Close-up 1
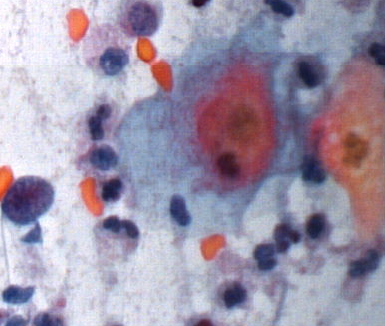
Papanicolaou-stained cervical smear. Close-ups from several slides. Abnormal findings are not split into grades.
Seen here: not suitable for evaluation.
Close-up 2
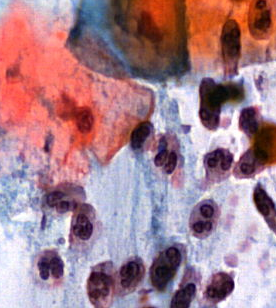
Normal, NILM.
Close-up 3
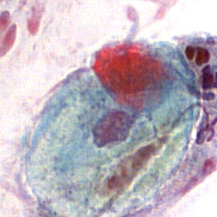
Normal, NILM.
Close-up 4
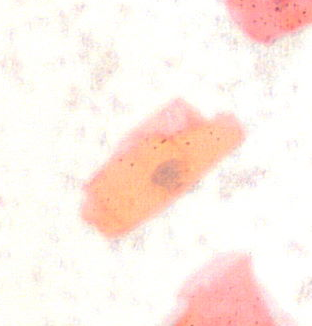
Interpretation: normal, NILM.
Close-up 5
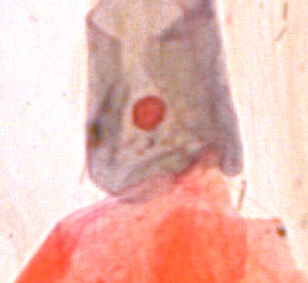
Seen here: normal, NILM.
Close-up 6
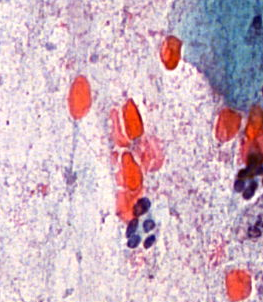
Interpretation: not suitable for evaluation.
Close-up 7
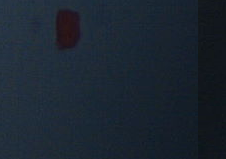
Classified as not suitable for evaluation.
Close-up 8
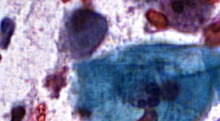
Interpretation: normal, NILM.